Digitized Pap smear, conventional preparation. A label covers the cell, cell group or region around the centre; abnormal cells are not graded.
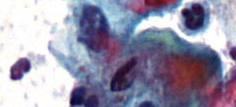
Screening result: not suitable for evaluation